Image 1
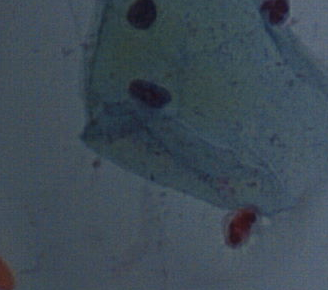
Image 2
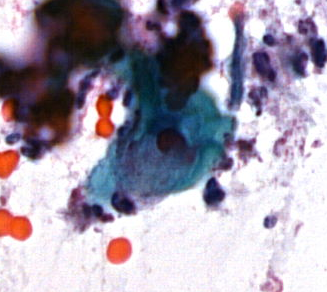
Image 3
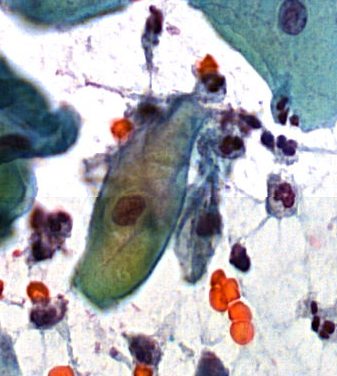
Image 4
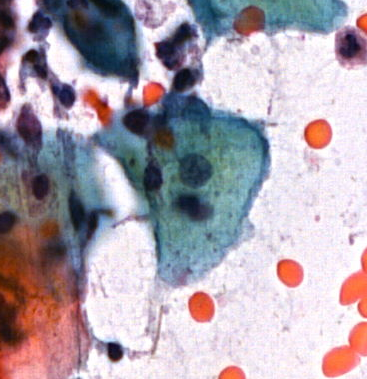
Digitized Pap smear, conventional preparation.
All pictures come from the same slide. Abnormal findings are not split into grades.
{"image_1": "normal cells (NILM)", "image_2": "normal cells (NILM)", "image_3": "normal cells (NILM)", "image_4": "normal cells (NILM)"}